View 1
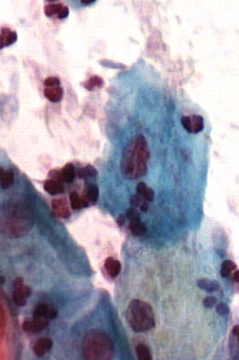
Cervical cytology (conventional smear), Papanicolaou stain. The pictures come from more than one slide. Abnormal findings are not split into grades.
Normal cells (NILM).
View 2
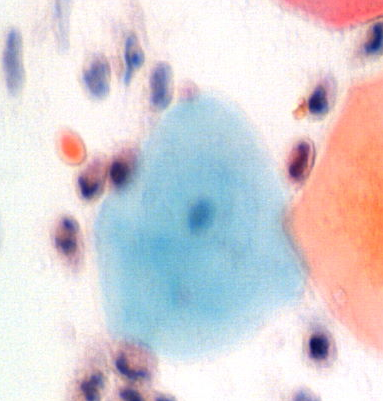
Interpretation: not interpretable.
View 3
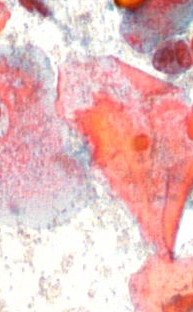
Normal cells (NILM).
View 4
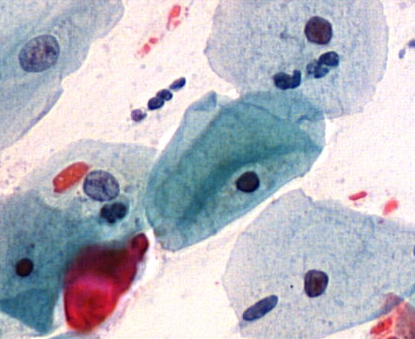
Normal cells (NILM).
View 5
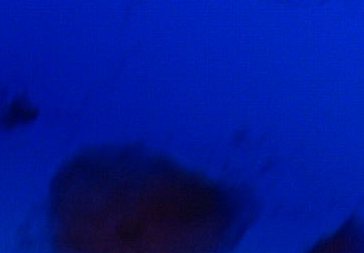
Seen here: not interpretable.